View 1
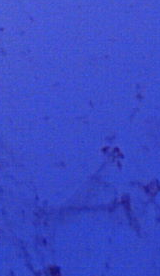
Digitized Pap smear, conventional preparation.
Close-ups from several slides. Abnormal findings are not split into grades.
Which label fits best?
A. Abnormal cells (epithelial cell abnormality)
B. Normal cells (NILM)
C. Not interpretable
C. Not interpretable
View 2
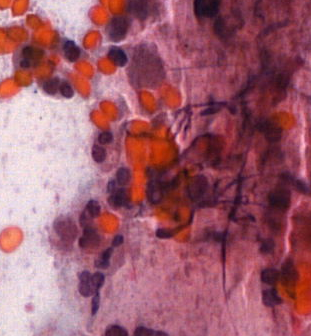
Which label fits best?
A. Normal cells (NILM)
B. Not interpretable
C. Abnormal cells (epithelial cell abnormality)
B. Not interpretable
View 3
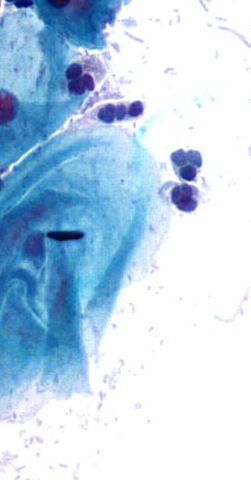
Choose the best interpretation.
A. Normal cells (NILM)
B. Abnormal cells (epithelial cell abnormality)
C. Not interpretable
A. Normal cells (NILM)